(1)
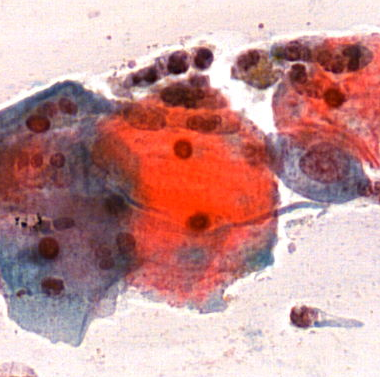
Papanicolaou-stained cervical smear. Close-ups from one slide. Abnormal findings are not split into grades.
Screening result: abnormal epithelial cells
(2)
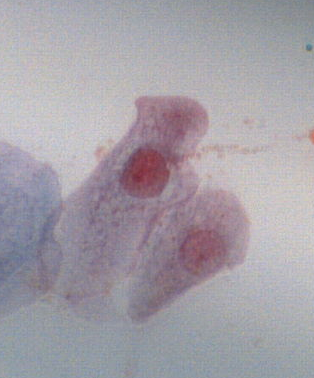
Screening result: abnormal epithelial cells
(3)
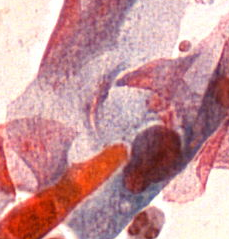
Screening result: abnormal epithelial cells
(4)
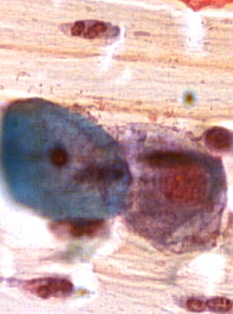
Screening result: abnormal epithelial cells